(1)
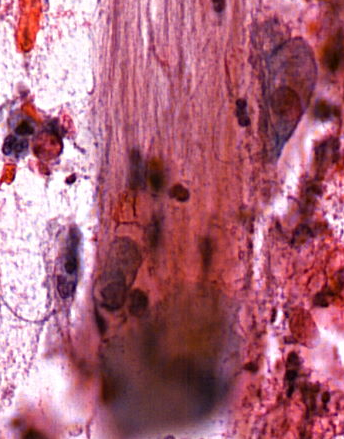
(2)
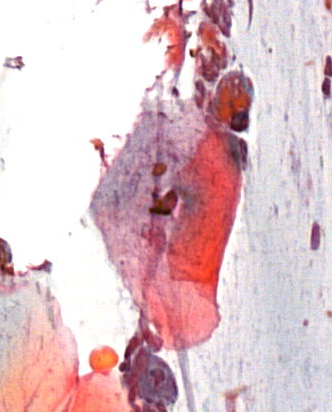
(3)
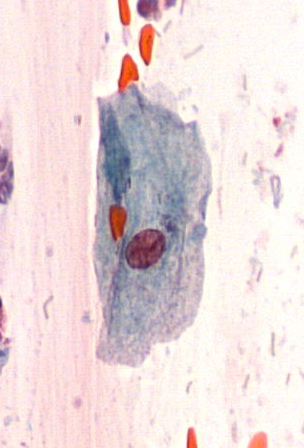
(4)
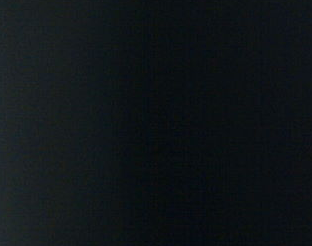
Papanicolaou-stained cervical smear.
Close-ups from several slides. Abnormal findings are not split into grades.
Image 1: normal, NILM
Image 2: normal, NILM
Image 3: abnormal cells (epithelial cell abnormality)
Image 4: unsuitable for assessment